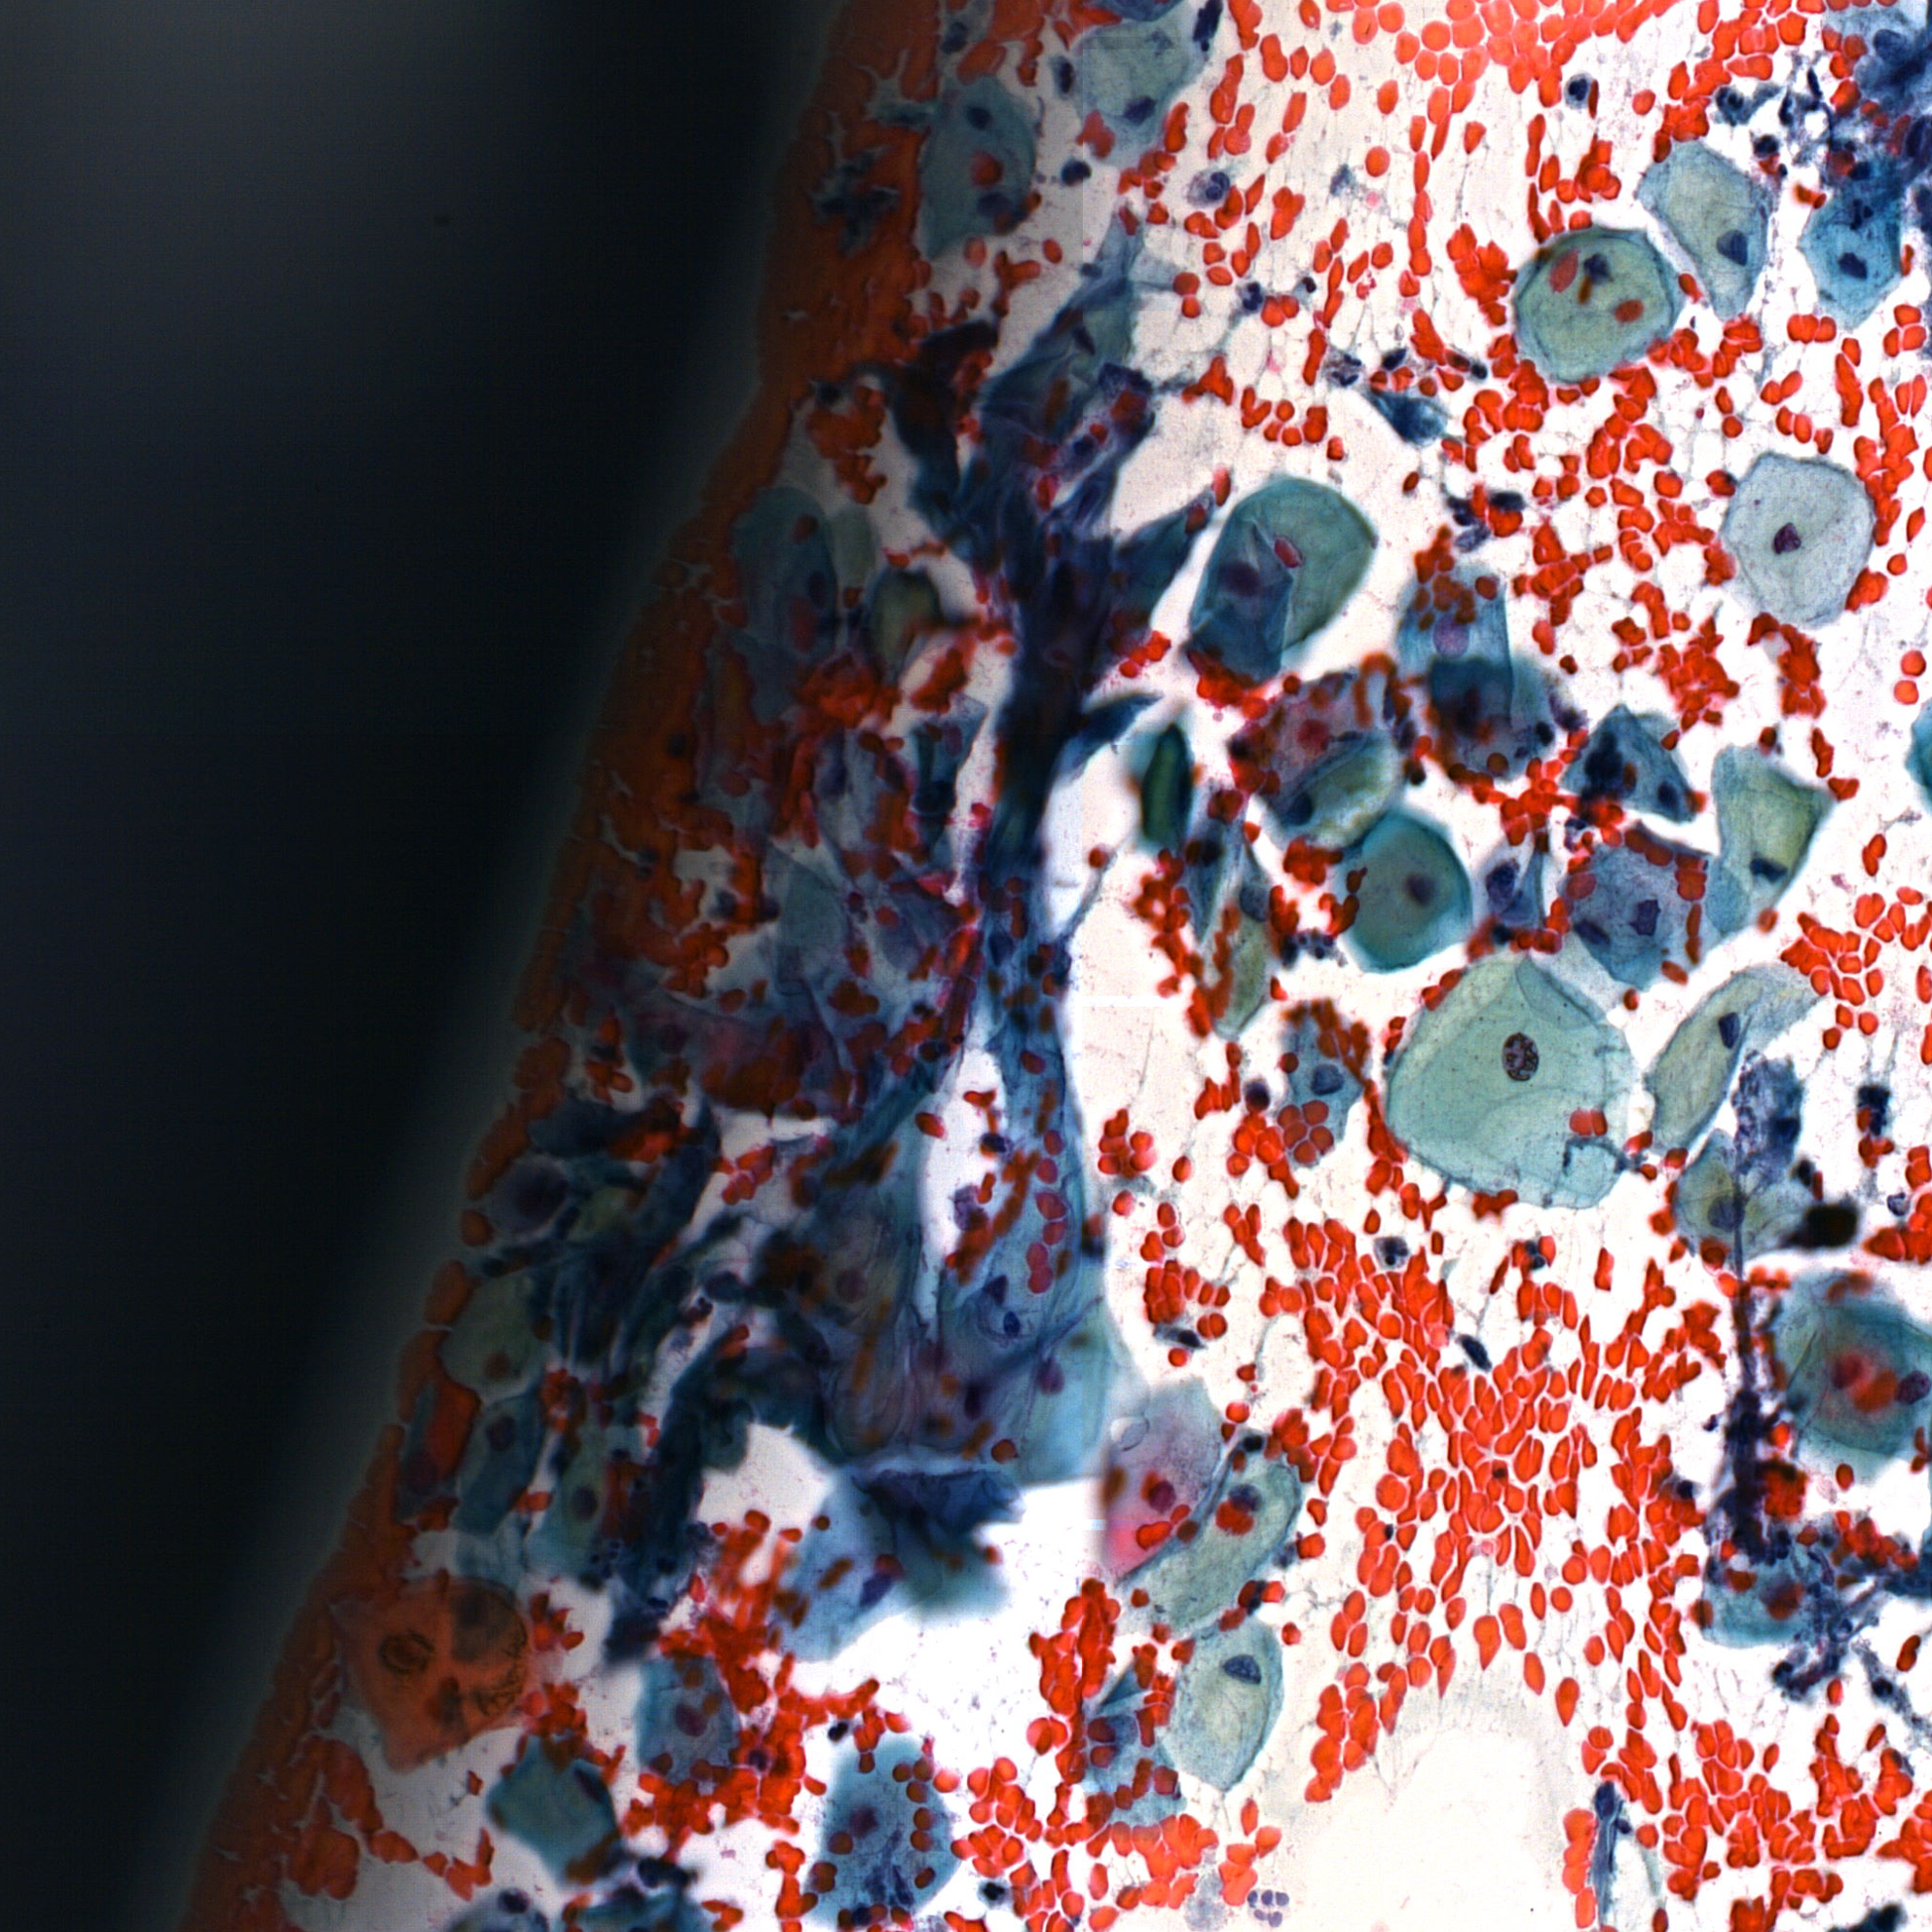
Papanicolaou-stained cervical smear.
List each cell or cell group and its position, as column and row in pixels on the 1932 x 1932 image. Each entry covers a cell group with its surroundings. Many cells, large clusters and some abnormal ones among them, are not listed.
Abnormal cells (epithelial cell abnormality): column 1762, row 44; column 1893, row 61; column 1873, row 242
Normal, NILM: column 821, row 550; column 1278, row 590; column 1505, row 1088; column 857, row 1202; column 1820, row 1376